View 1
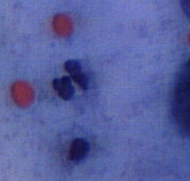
Cervical cytology (conventional smear), Papanicolaou stain.
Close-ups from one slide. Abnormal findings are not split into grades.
Seen here: not suitable for evaluation.
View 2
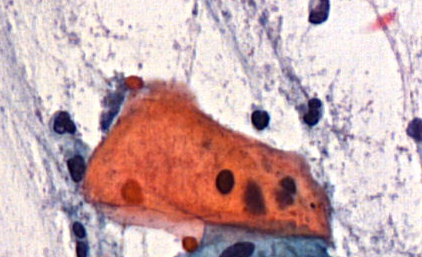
Classified as negative for intraepithelial lesion or malignancy (NILM).
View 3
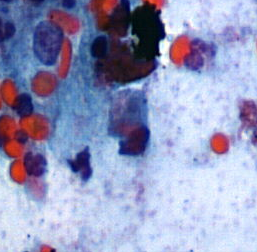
Read as not suitable for evaluation.